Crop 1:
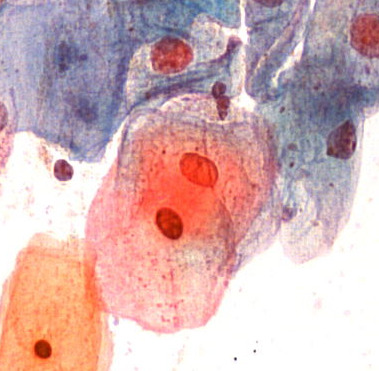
Papanicolaou-stained cervical smear.
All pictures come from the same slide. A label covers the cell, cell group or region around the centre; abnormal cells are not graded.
Screening result: epithelial cell abnormality
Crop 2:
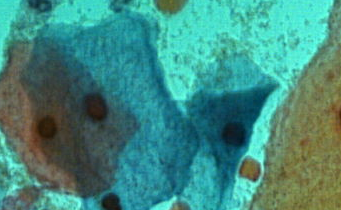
Screening result: negative for intraepithelial lesion or malignancy (NILM)
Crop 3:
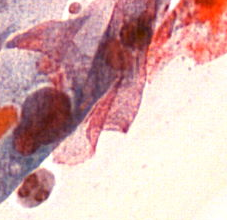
Screening result: epithelial cell abnormality
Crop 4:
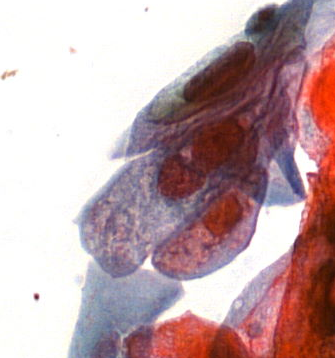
Screening result: epithelial cell abnormality